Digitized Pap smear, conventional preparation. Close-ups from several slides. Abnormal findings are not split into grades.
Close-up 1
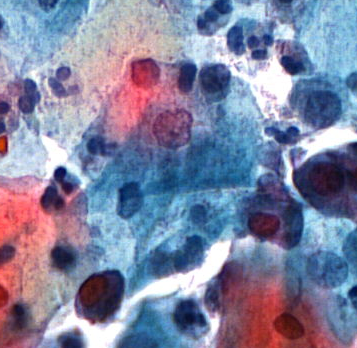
Seen here: normal, NILM.
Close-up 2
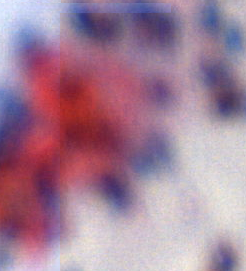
Read as unsuitable for assessment.
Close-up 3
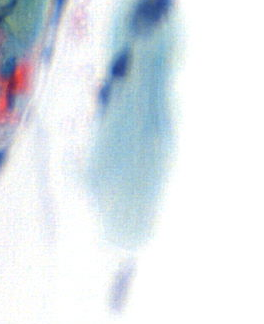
Unsuitable for assessment.